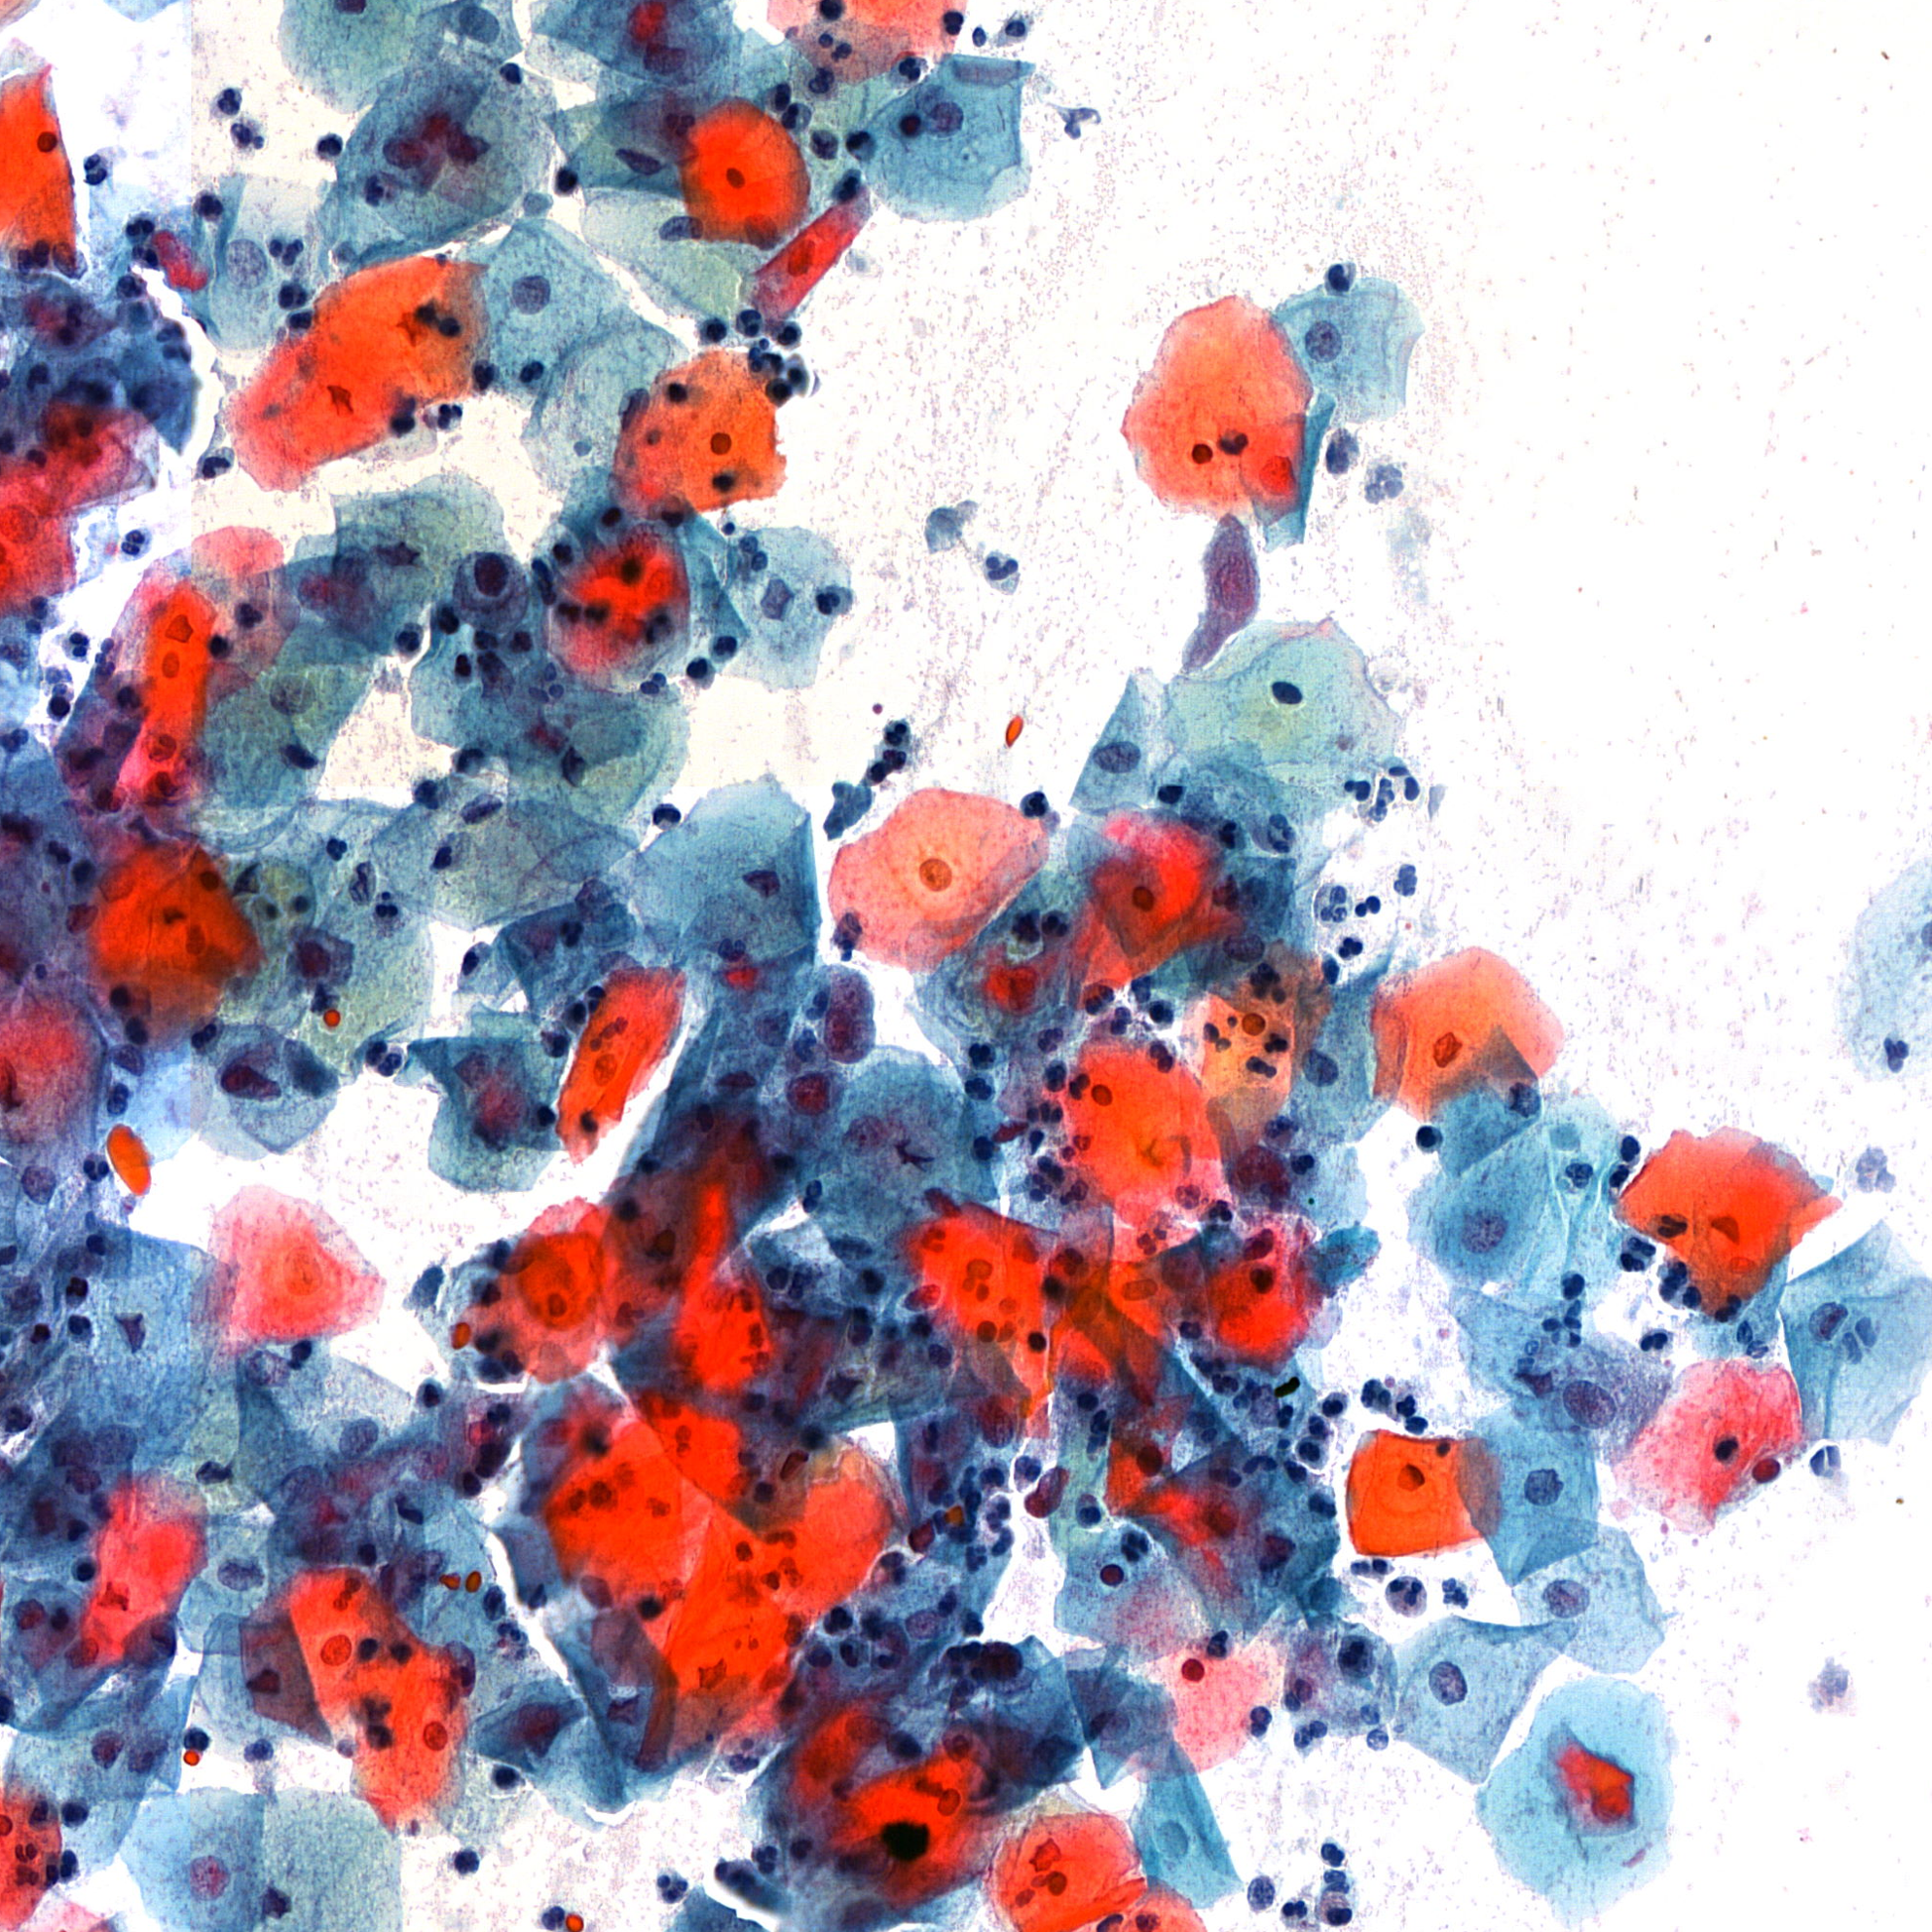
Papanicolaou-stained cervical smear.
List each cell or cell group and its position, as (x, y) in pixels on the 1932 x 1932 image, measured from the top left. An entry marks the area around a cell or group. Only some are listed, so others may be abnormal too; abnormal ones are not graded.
Abnormal epithelial cells: (255, 1098)
Normal, NILM: (733, 175); (1266, 392); (703, 430); (661, 593); (788, 613); (168, 692); (939, 879); (1147, 904); (595, 1080); (51, 1282)